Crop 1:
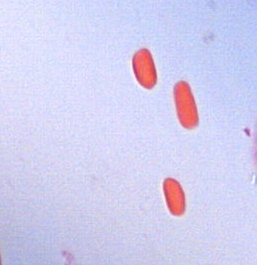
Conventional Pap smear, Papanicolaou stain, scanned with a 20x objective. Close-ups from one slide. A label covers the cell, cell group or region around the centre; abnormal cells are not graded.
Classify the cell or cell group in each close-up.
Read as unsuitable for assessment.
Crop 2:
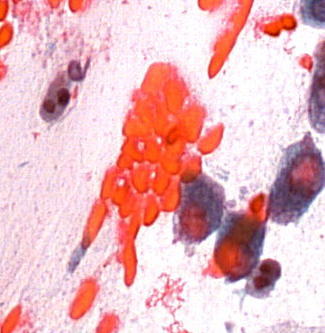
Seen here: normal cells (NILM).
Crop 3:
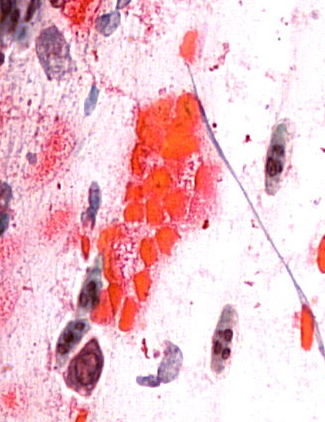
Unsuitable for assessment.
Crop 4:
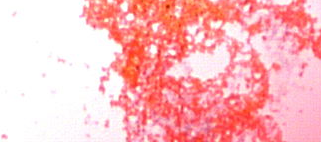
Classified as unsuitable for assessment.
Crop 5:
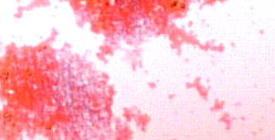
Interpretation: unsuitable for assessment.
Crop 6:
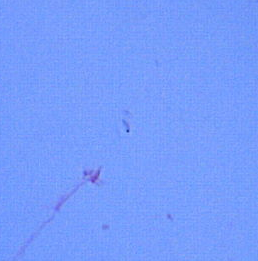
Seen here: unsuitable for assessment.
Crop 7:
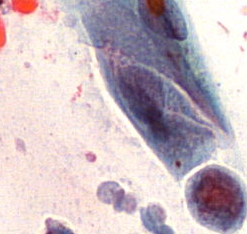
Epithelial cell abnormality.
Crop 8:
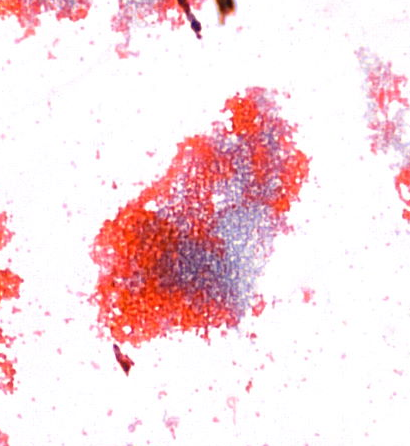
Unsuitable for assessment.